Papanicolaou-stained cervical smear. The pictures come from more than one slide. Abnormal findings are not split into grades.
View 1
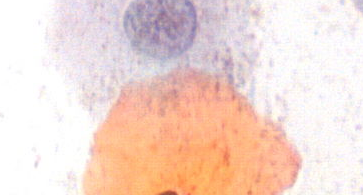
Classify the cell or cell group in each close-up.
Classified as epithelial cell abnormality.
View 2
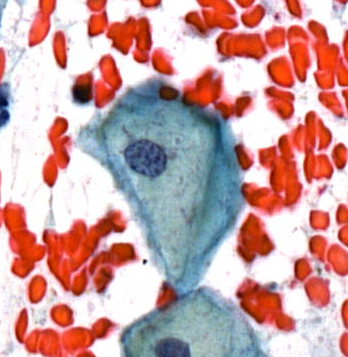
Read as epithelial cell abnormality.
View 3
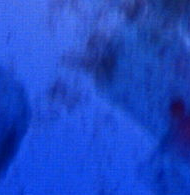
Classified as not suitable for evaluation.
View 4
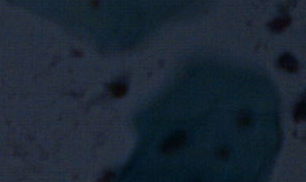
Classified as not suitable for evaluation.
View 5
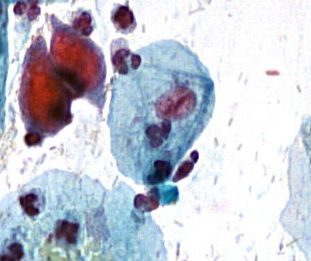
Seen here: no epithelial abnormality (NILM).